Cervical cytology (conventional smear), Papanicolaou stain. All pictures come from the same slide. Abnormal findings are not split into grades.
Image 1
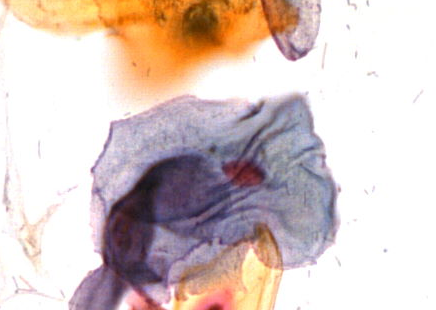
Interpretation: normal, NILM.
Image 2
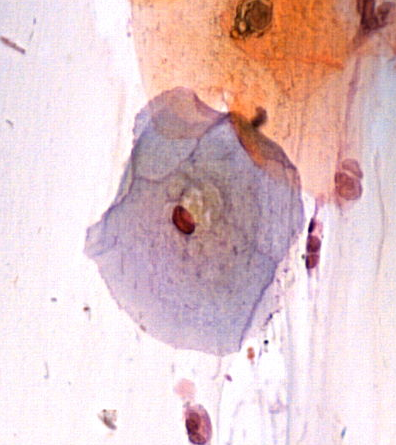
Read as normal, NILM.
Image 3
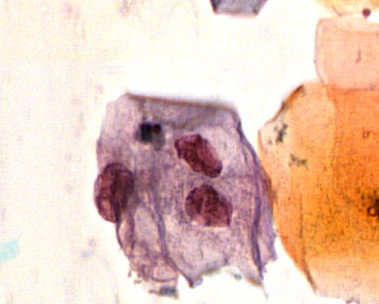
Read as epithelial cell abnormality.